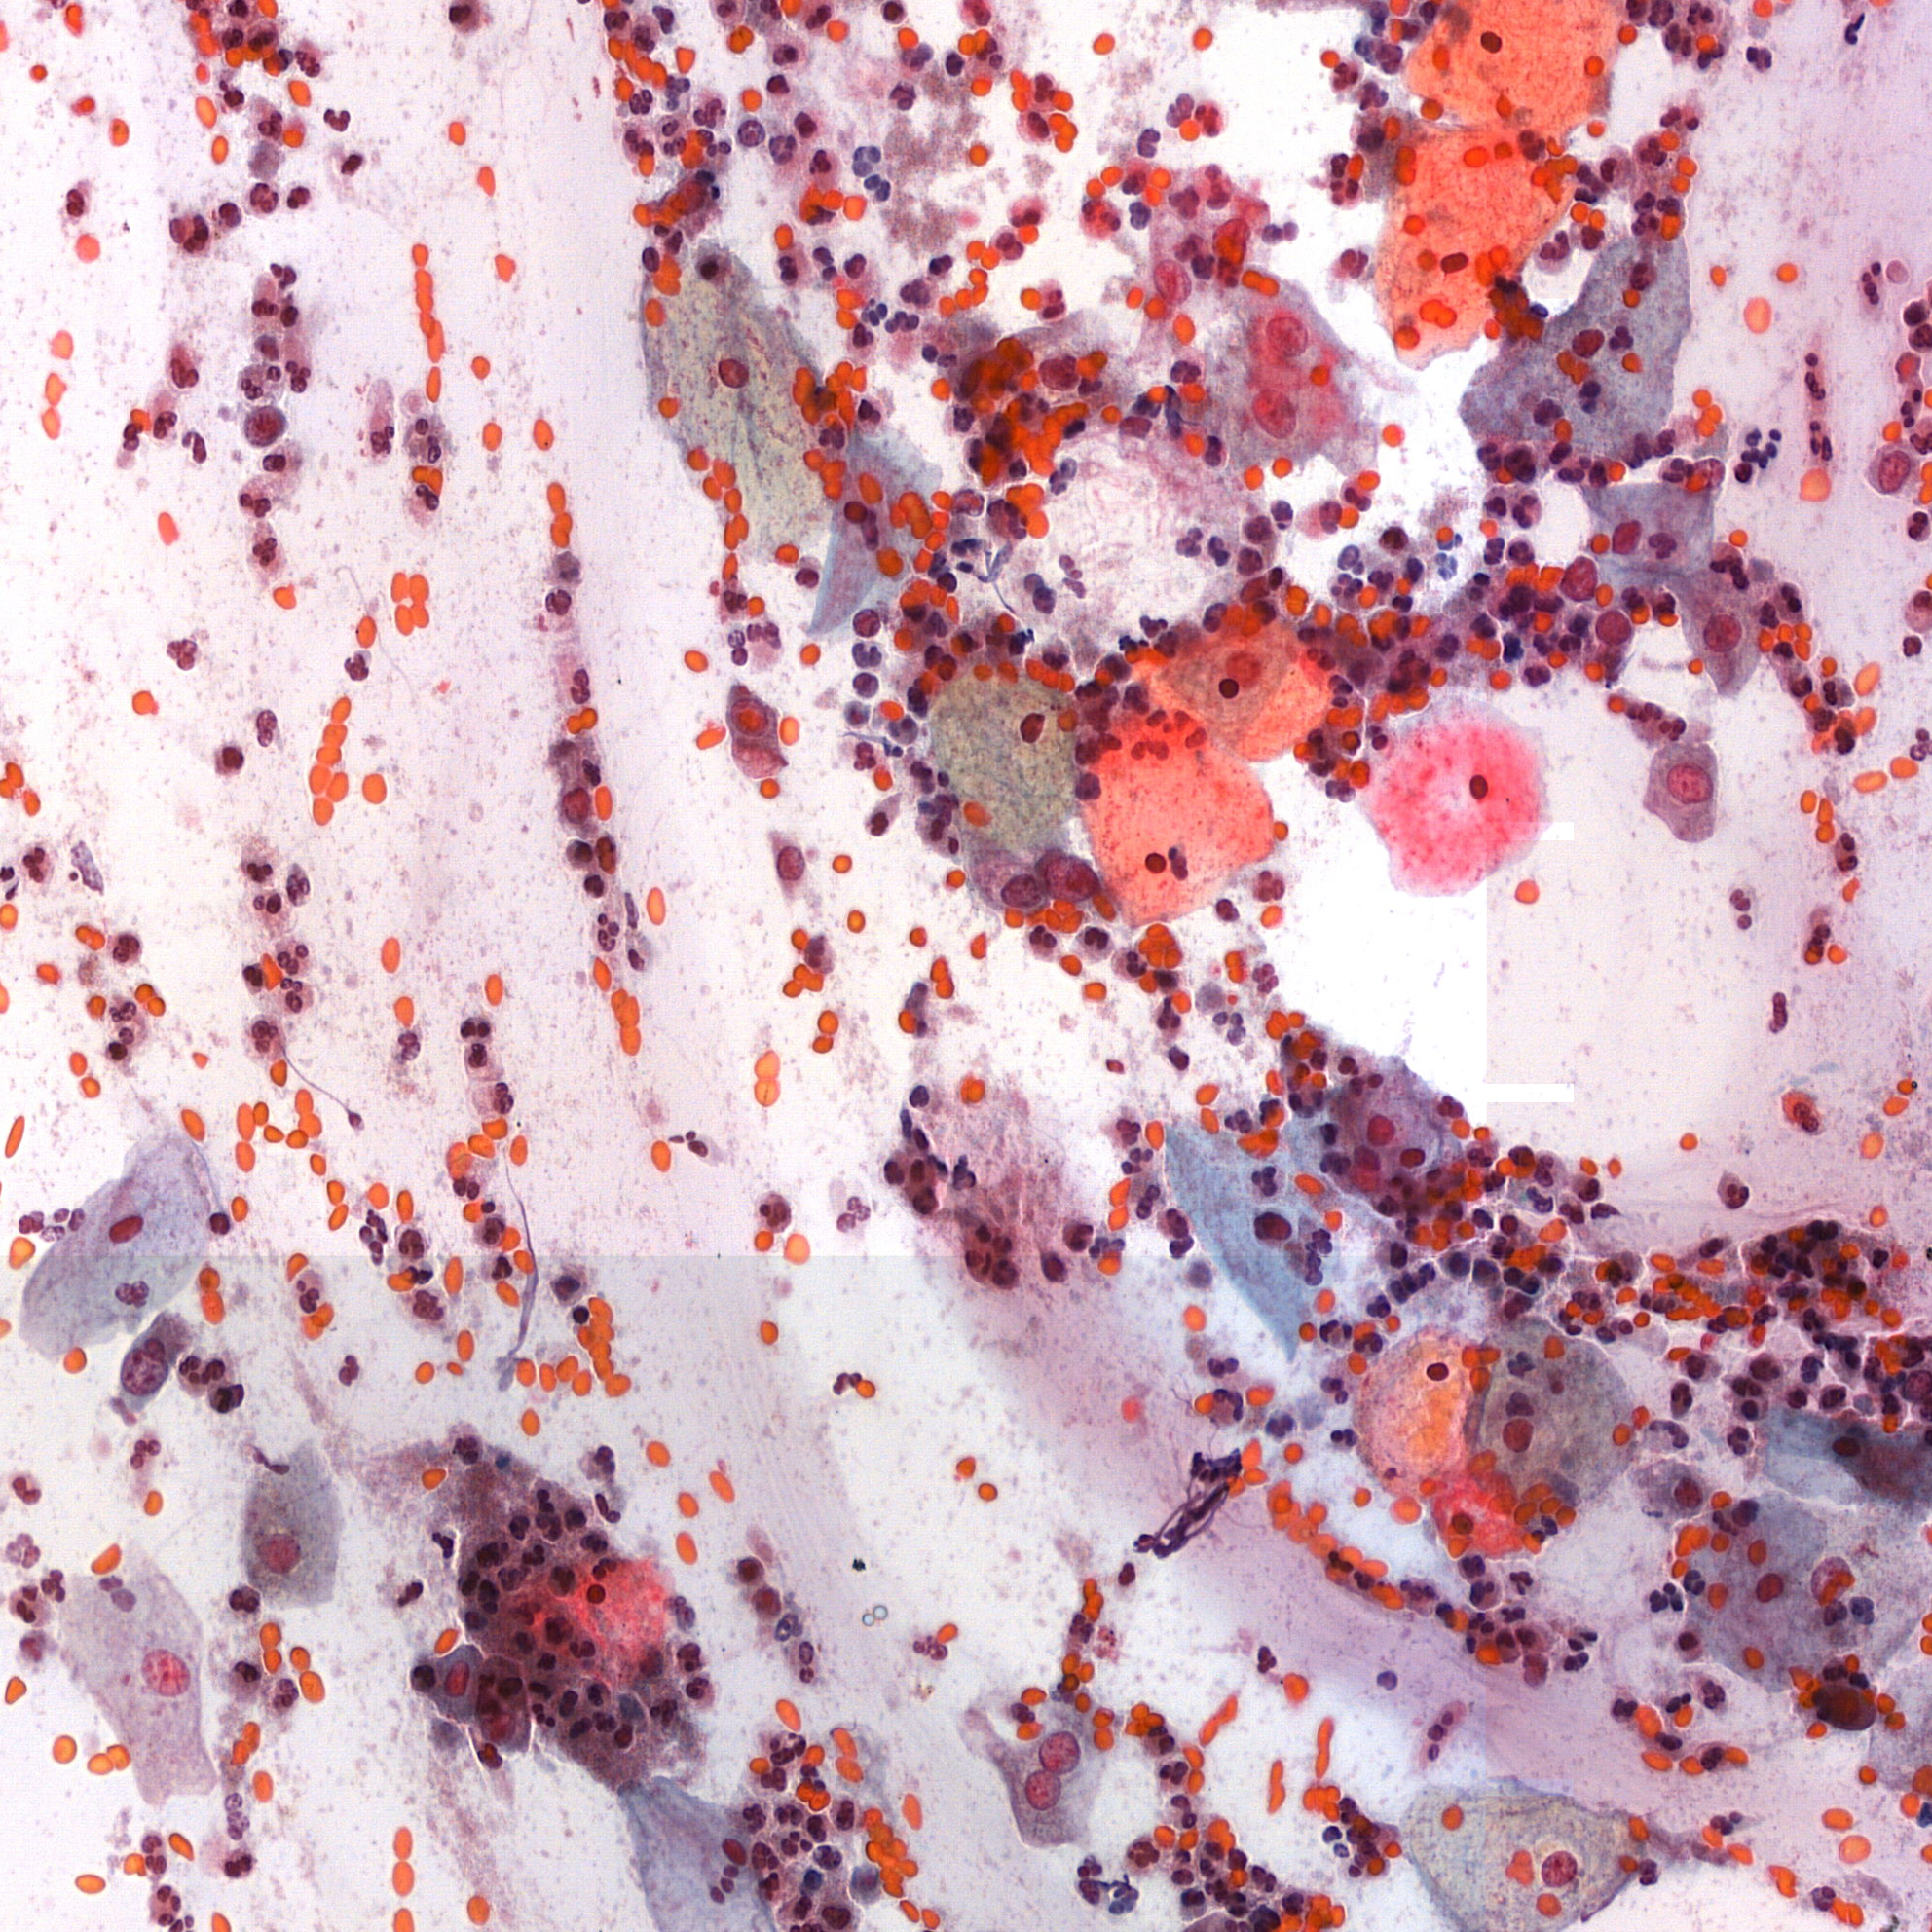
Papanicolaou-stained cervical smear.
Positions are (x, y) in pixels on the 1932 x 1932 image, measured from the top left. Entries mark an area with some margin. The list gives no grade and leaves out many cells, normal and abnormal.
Normal cells (NILM): (1340, 1146); (1243, 1235); (1451, 1448)
Not suitable for evaluation: (238, 31); (1019, 458); (855, 615); (1702, 1208); (1724, 1292); (226, 1380); (584, 1690)